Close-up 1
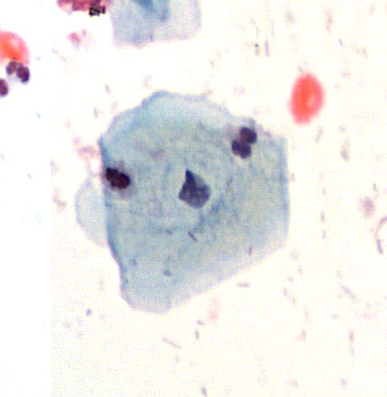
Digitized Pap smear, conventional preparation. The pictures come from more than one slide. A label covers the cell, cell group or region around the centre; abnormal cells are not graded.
Normal, NILM.
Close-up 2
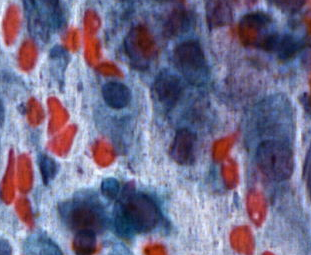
Normal, NILM.
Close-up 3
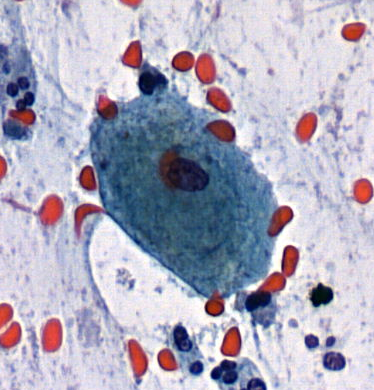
Normal, NILM.